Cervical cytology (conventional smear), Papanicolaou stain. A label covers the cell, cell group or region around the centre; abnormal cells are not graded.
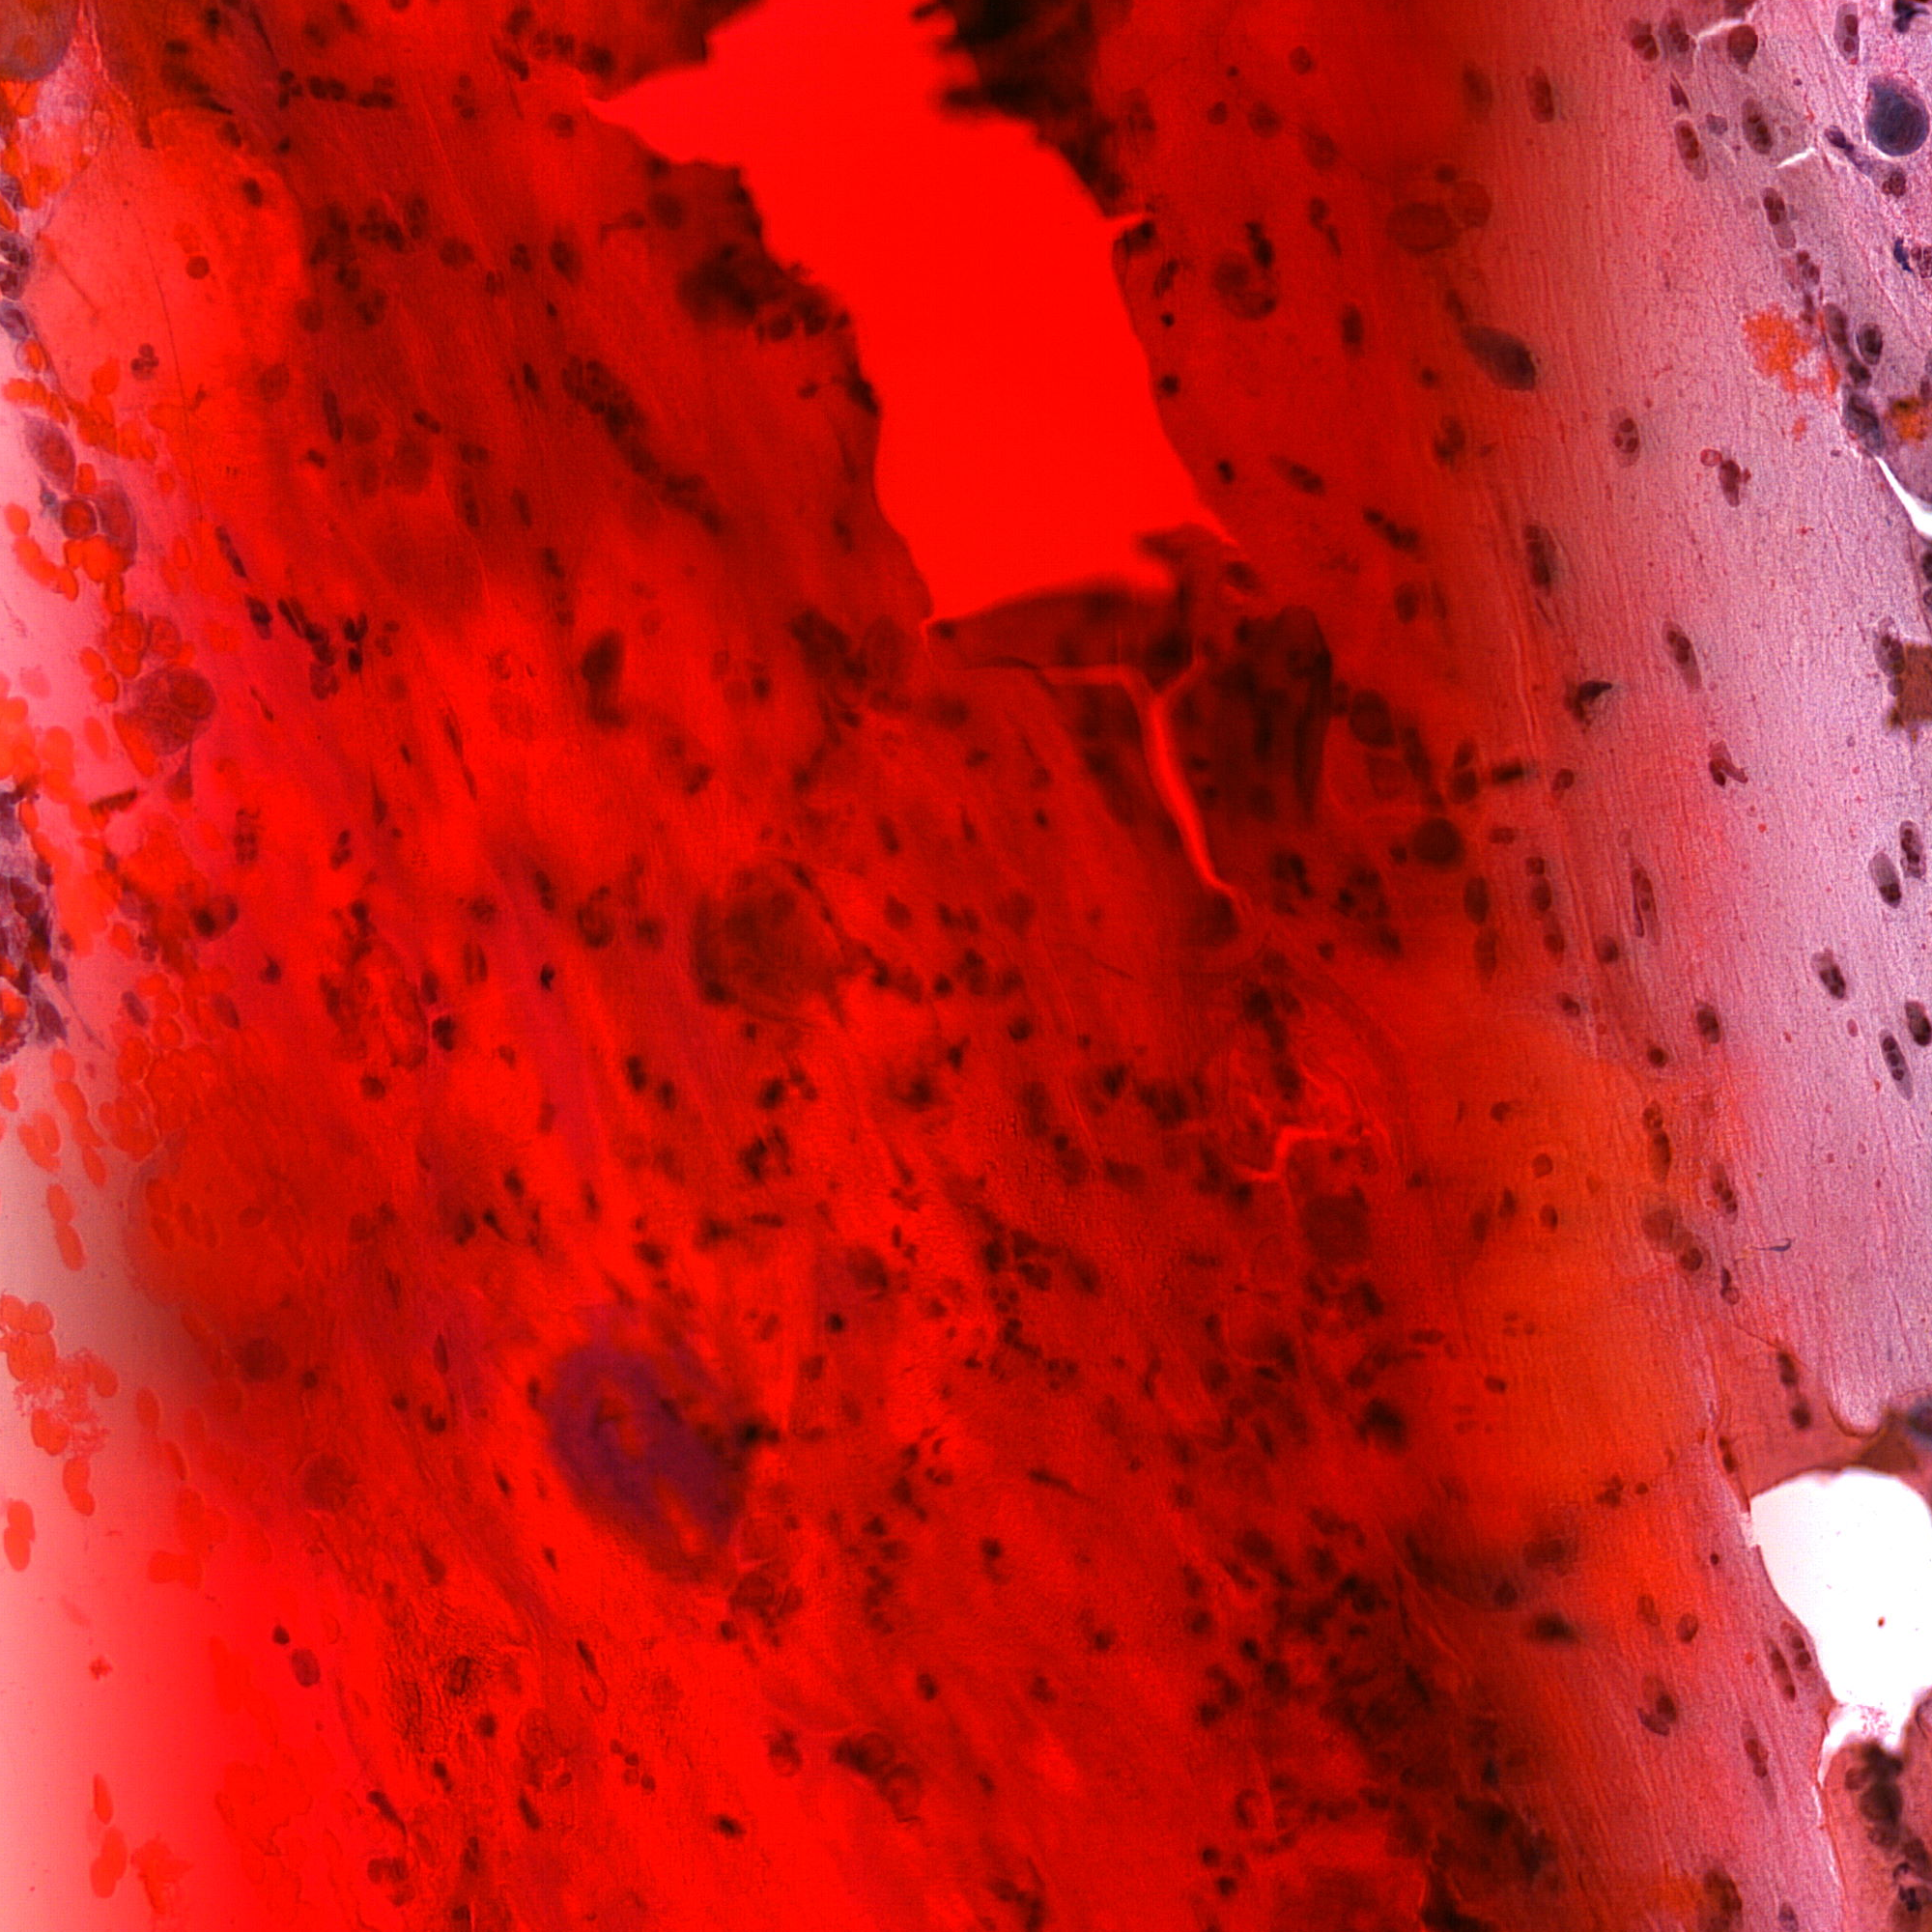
Screening result: unsuitable for assessment